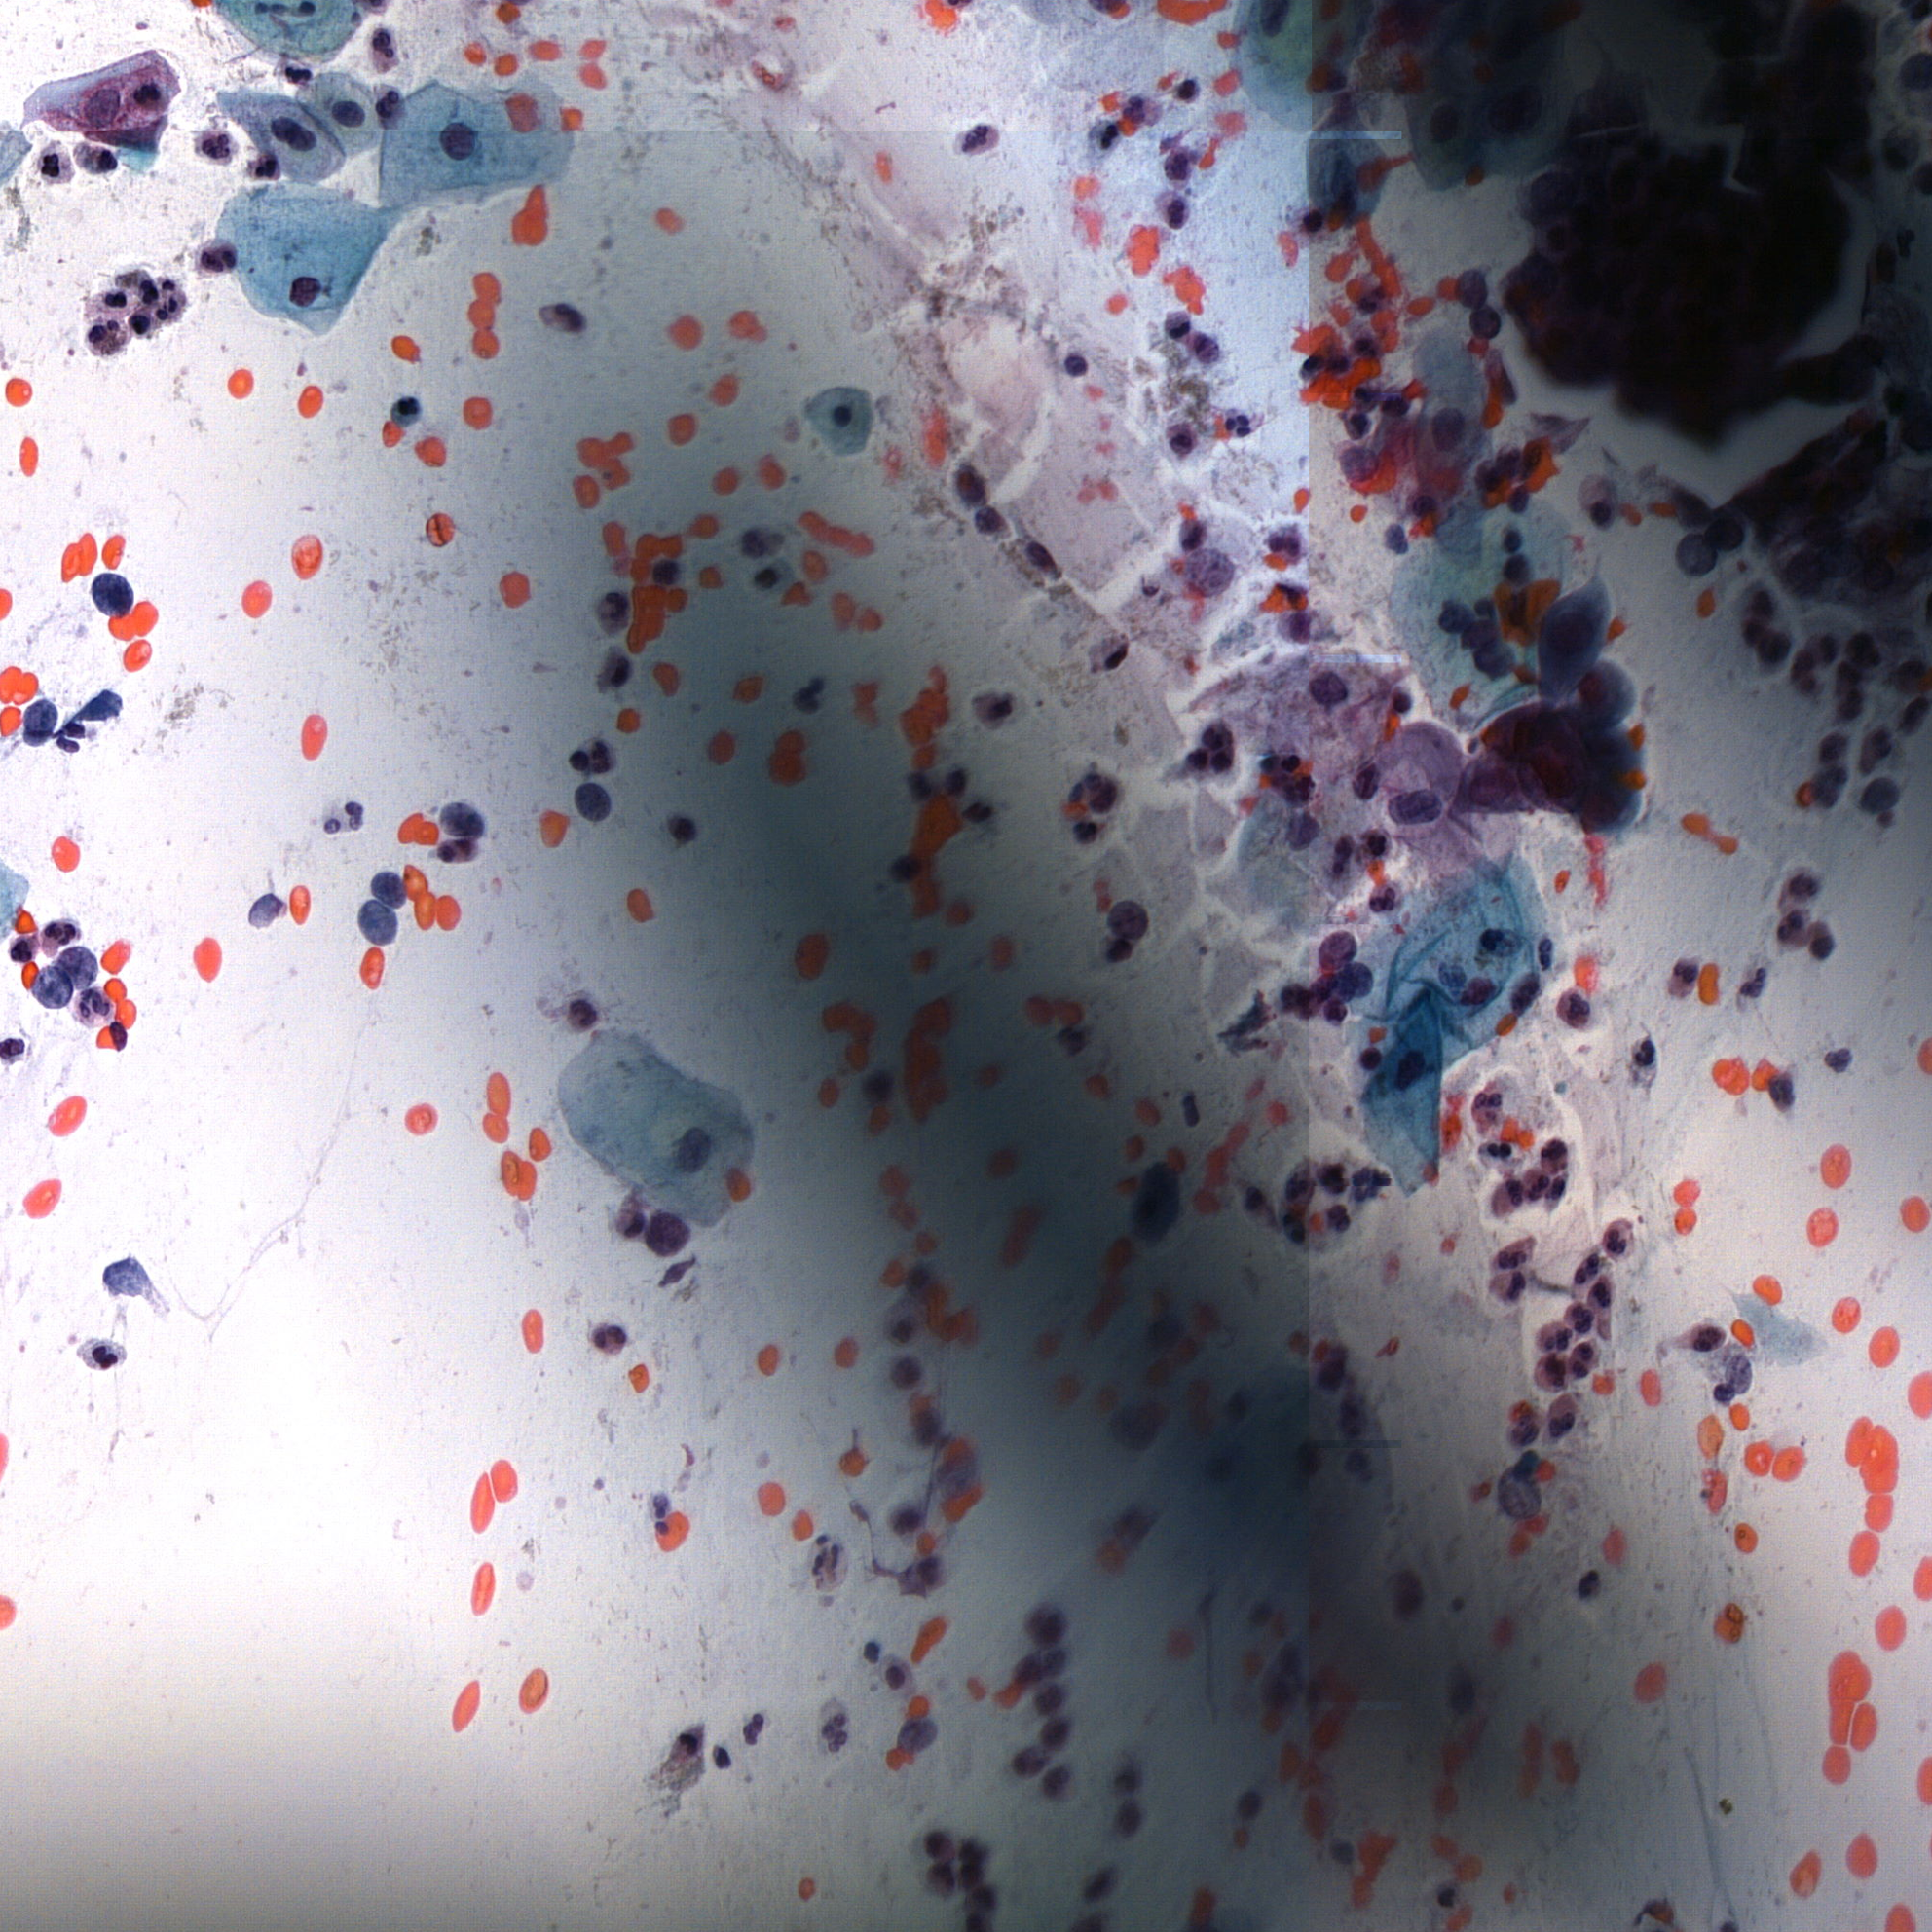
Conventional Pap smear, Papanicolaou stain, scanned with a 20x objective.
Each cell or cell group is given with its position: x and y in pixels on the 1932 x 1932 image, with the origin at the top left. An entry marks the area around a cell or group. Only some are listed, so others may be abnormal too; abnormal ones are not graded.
Normal cells (NILM): x=467, y=131; x=1269, y=474; x=1312, y=715; x=642, y=1075